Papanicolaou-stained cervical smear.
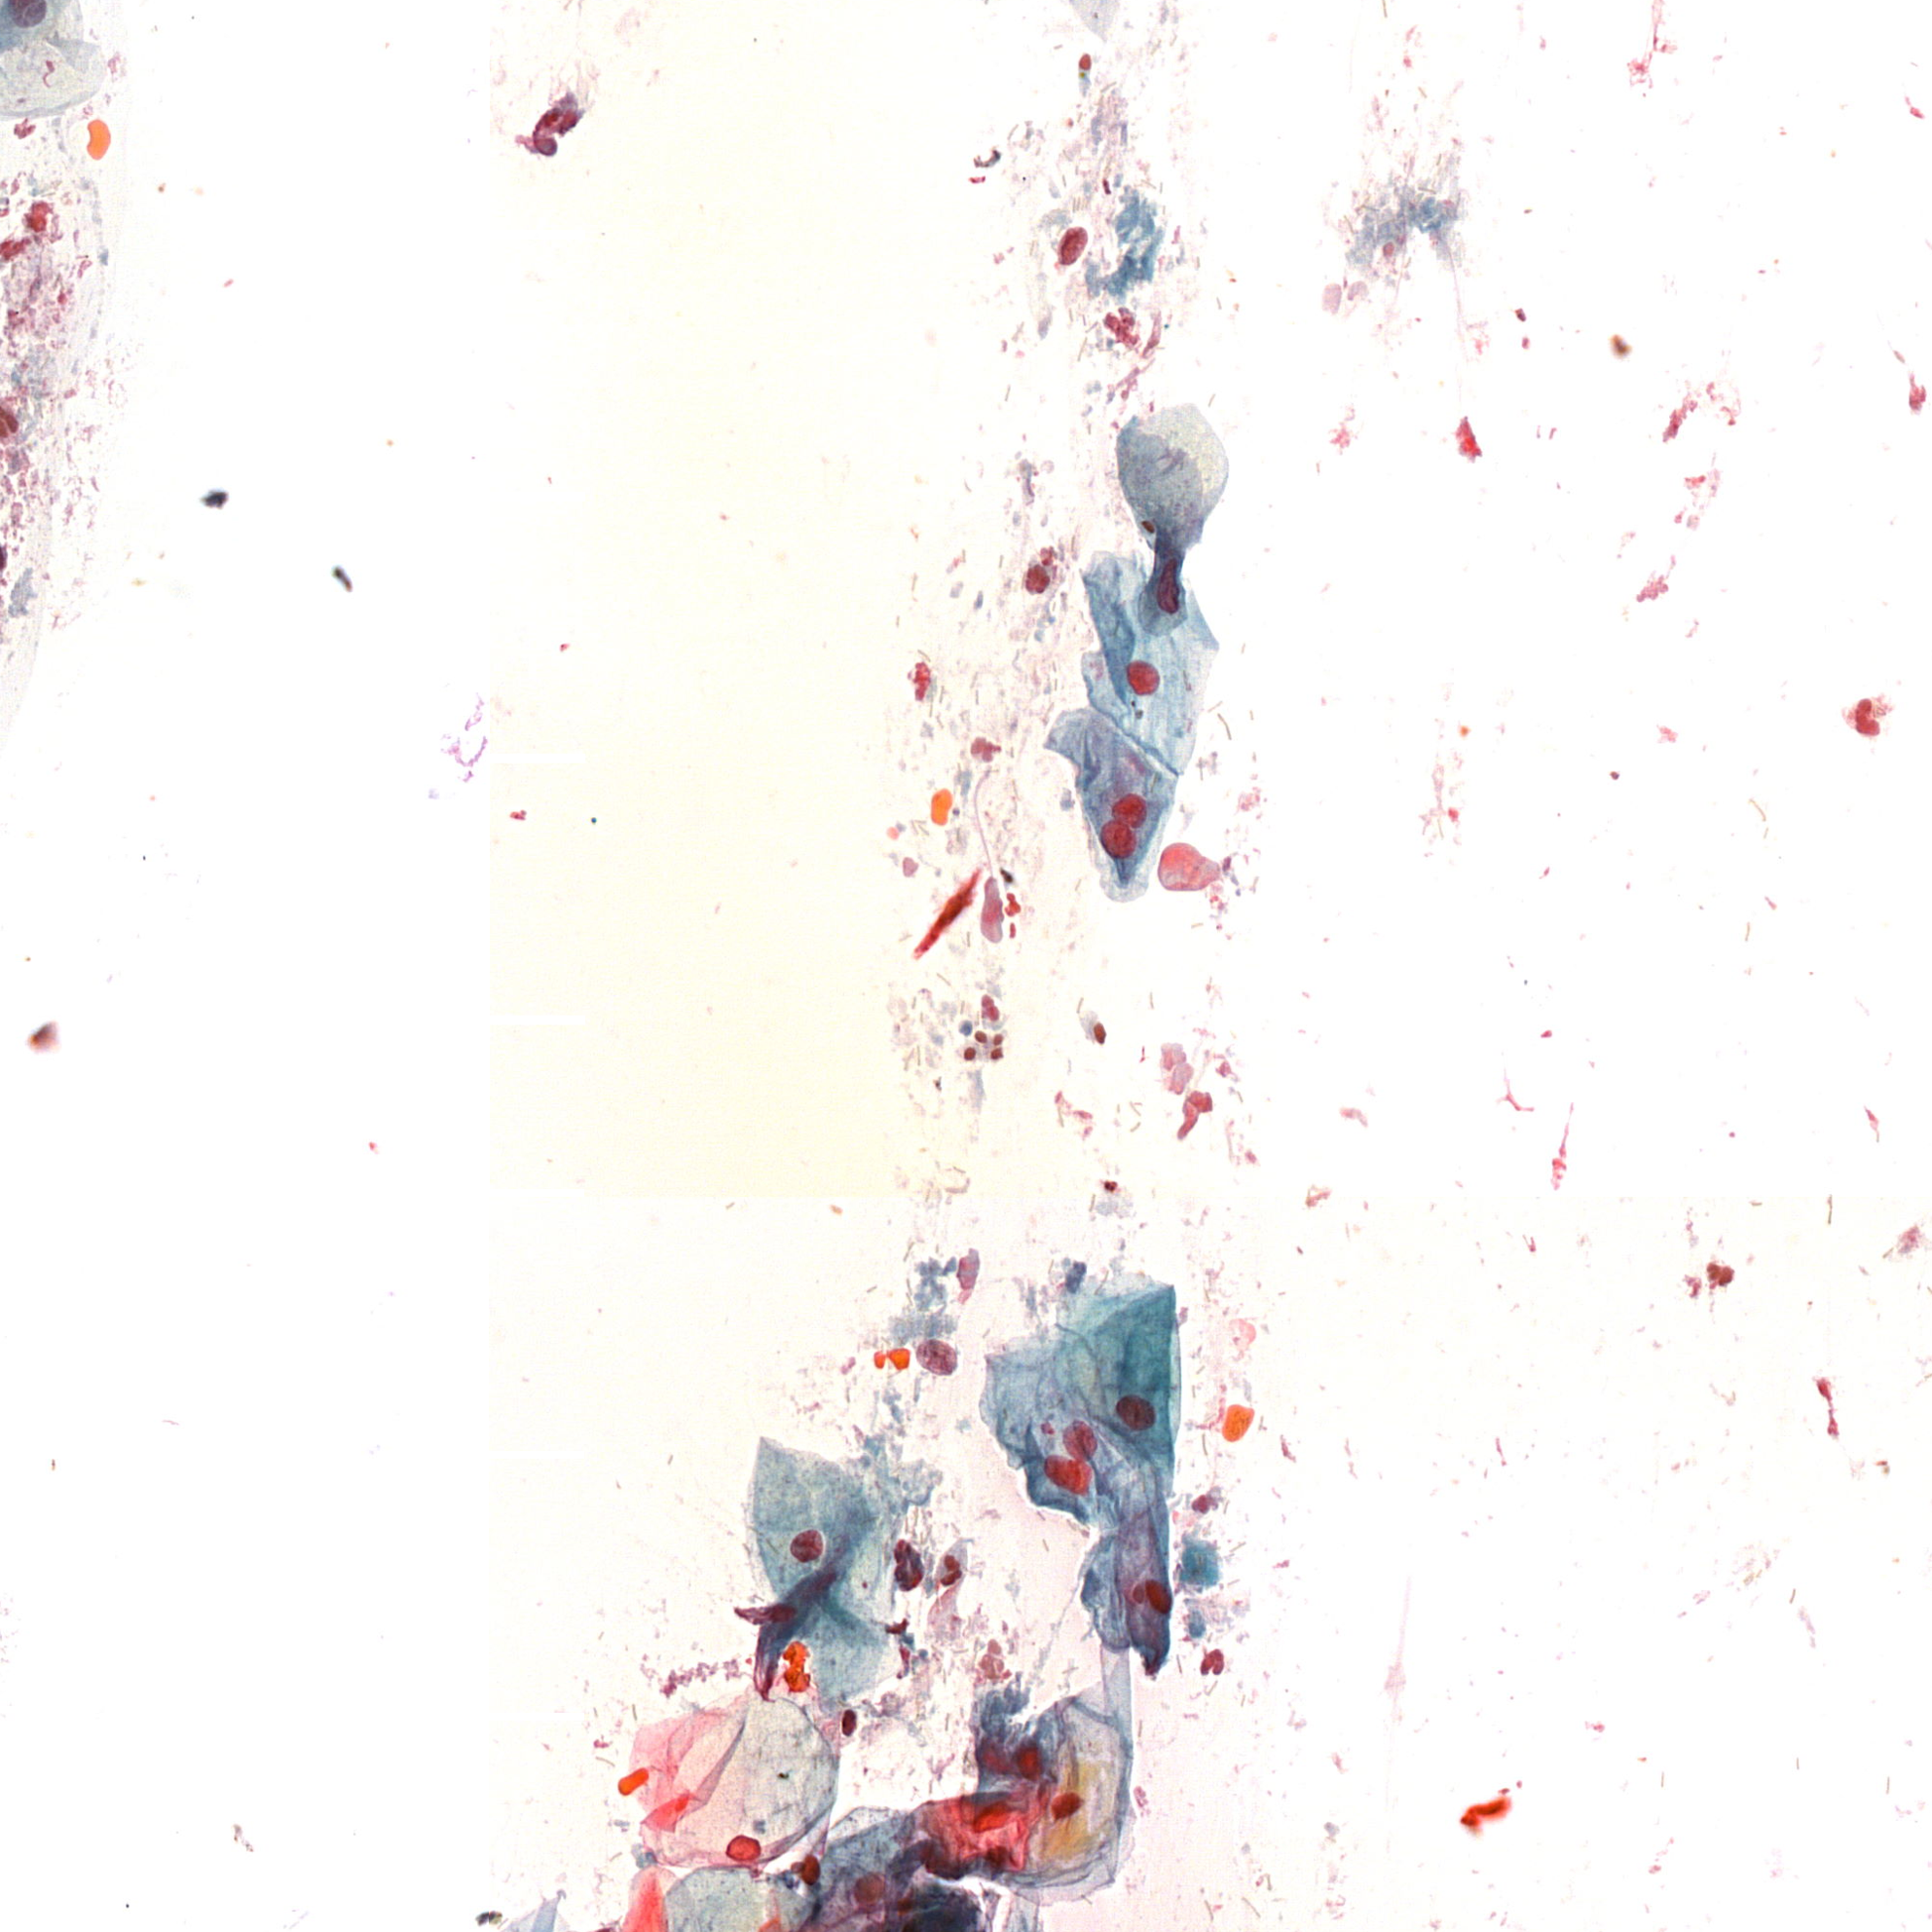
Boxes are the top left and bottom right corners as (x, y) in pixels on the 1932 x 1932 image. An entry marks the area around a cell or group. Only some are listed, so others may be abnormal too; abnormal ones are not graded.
1. Normal, NILM: (887, 1611), (1219, 1931)